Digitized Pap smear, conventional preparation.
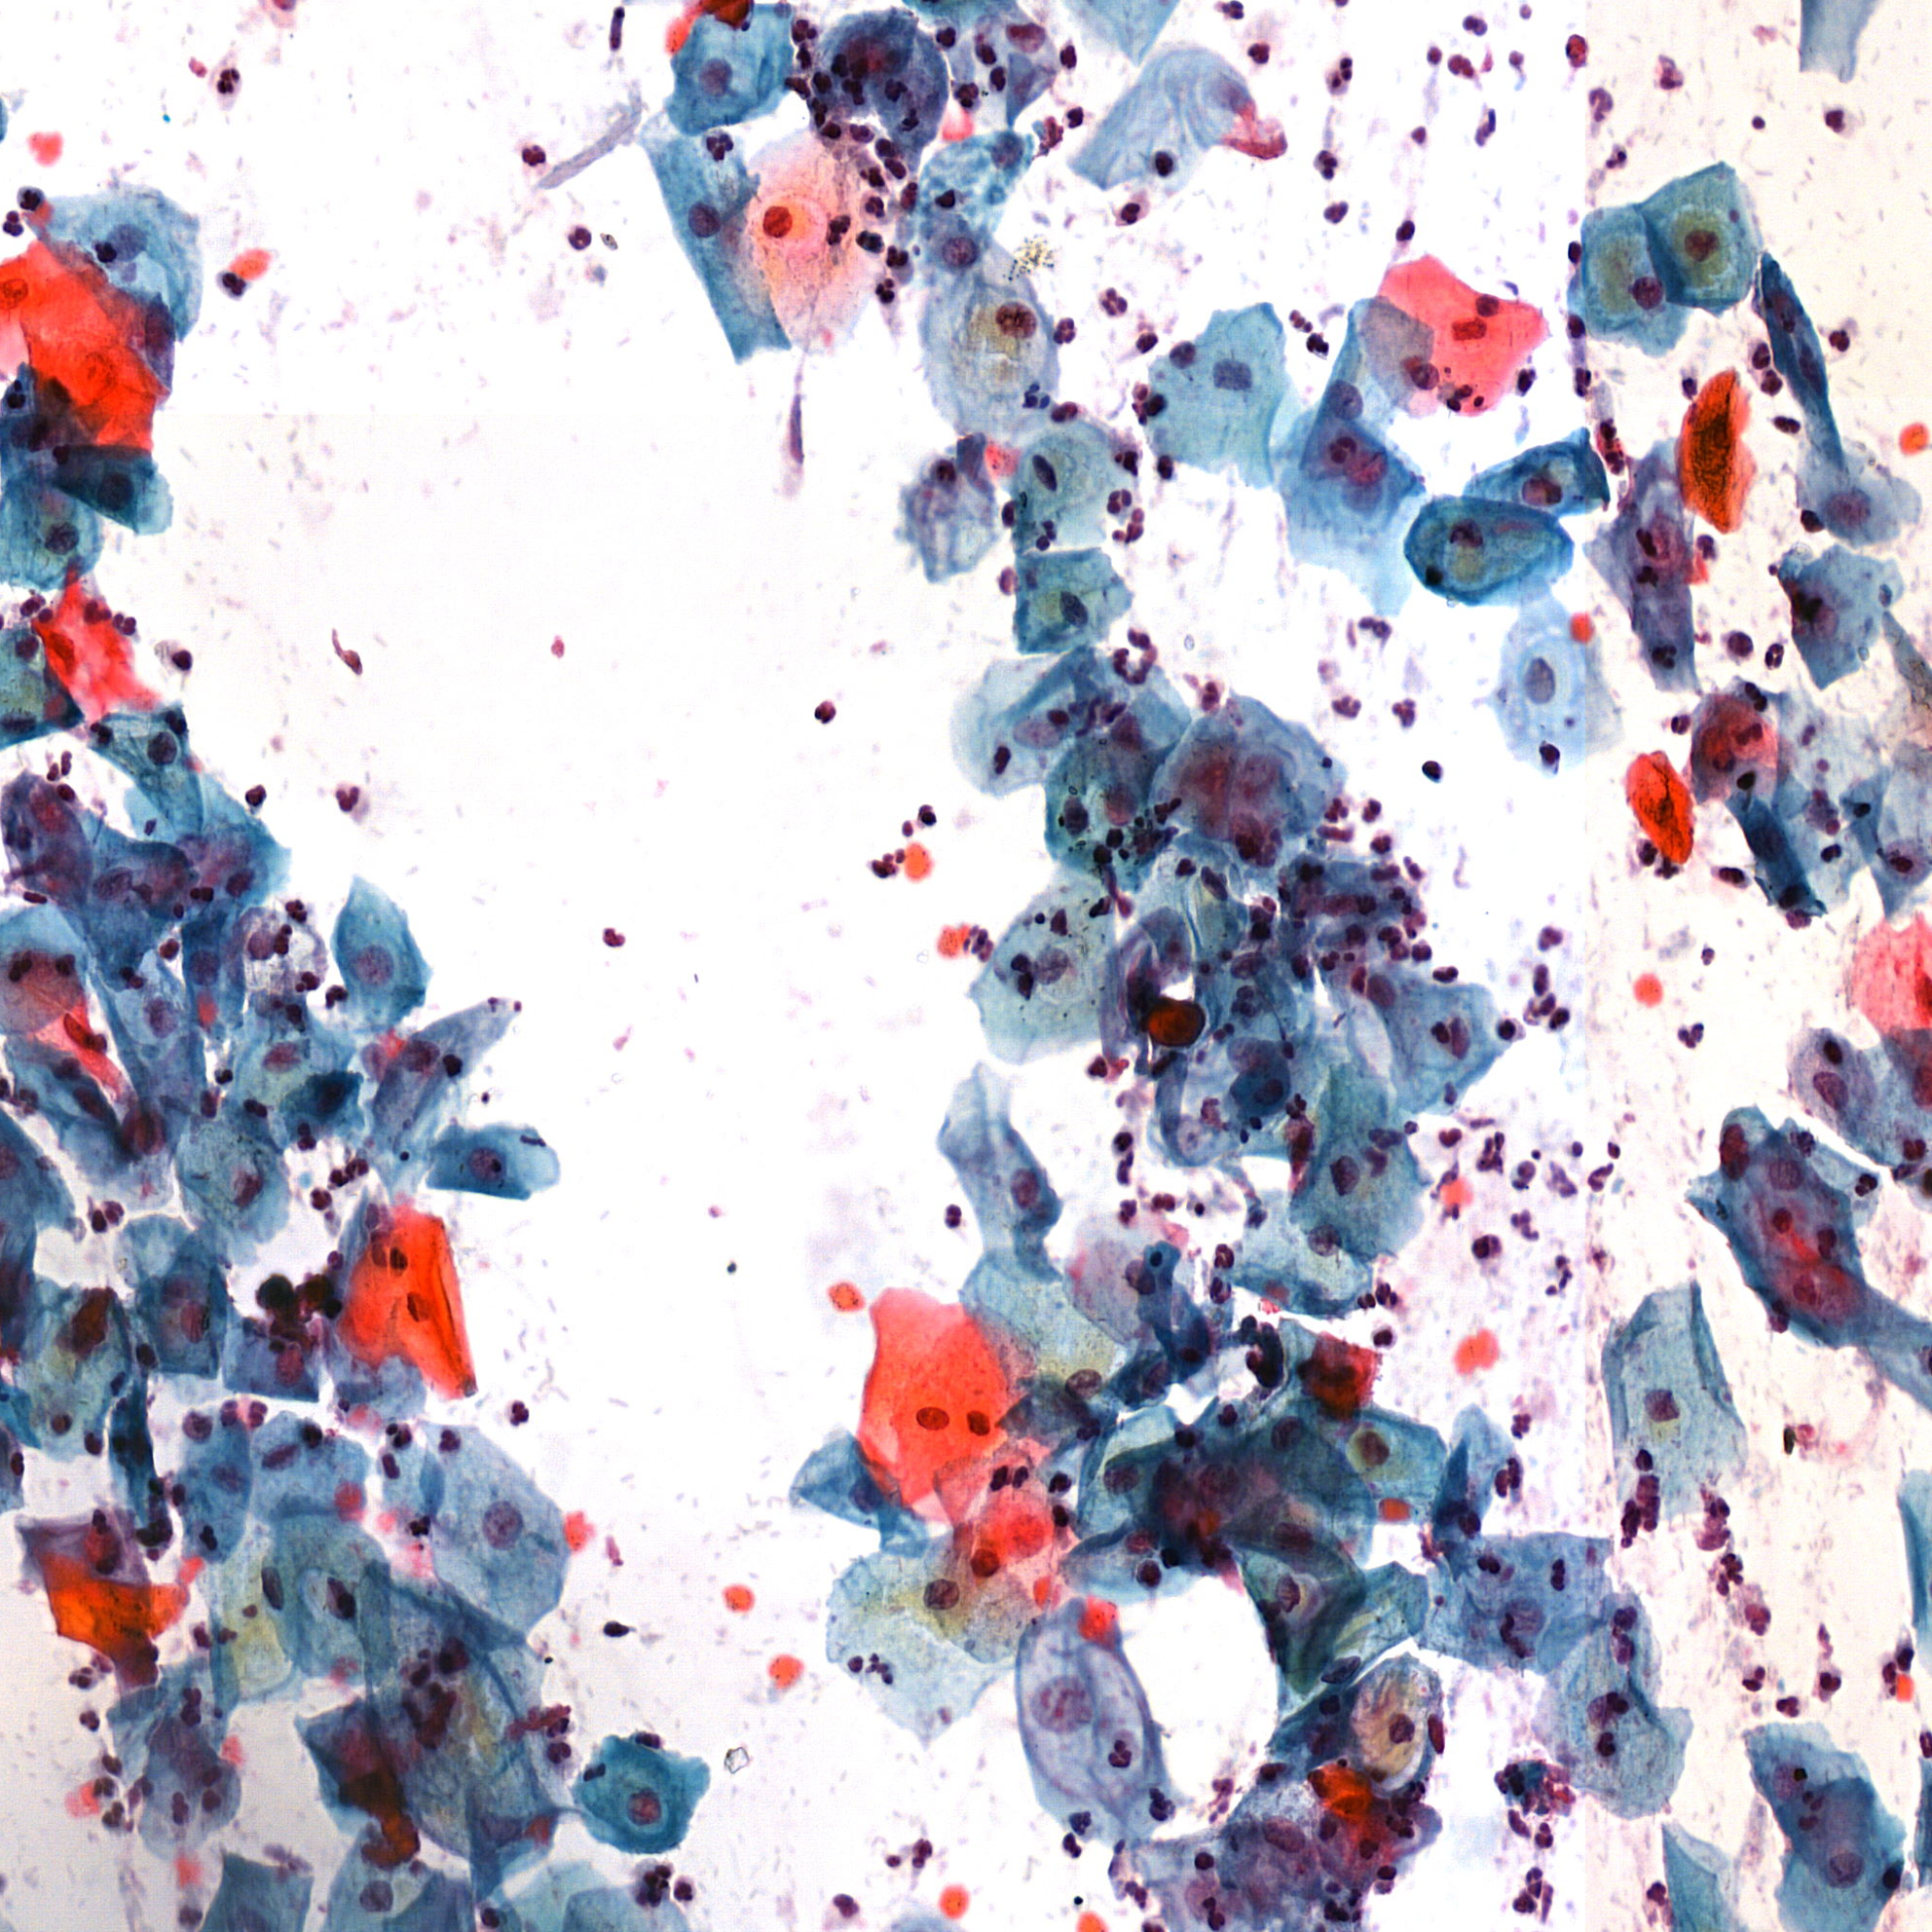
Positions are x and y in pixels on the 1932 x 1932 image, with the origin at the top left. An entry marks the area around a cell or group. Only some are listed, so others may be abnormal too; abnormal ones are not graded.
Abnormal epithelial cells: x=1557, y=687; x=1869, y=1091
Negative for intraepithelial lesion or malignancy (NILM): x=1127, y=19; x=1170, y=112; x=1669, y=259; x=128, y=279; x=1218, y=389; x=96, y=494; x=1859, y=617; x=1672, y=1391; x=1820, y=1797; x=641, y=1812; x=600, y=1906
Unsuitable for assessment: x=1920, y=1553